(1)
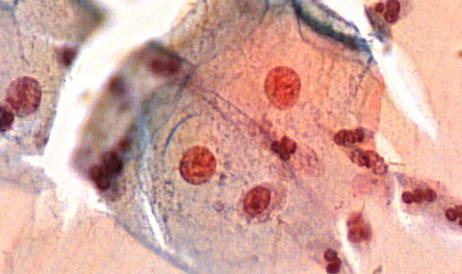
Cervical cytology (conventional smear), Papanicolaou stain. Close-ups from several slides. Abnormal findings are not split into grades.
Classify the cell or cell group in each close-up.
Seen here: normal cells (NILM).
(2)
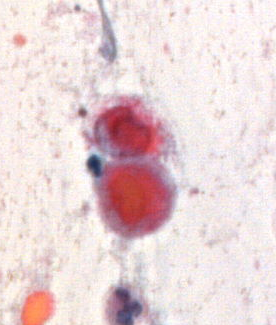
Classified as unsuitable for assessment.
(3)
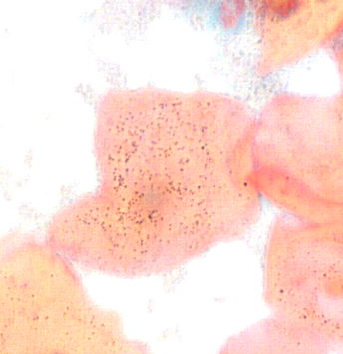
Seen here: unsuitable for assessment.